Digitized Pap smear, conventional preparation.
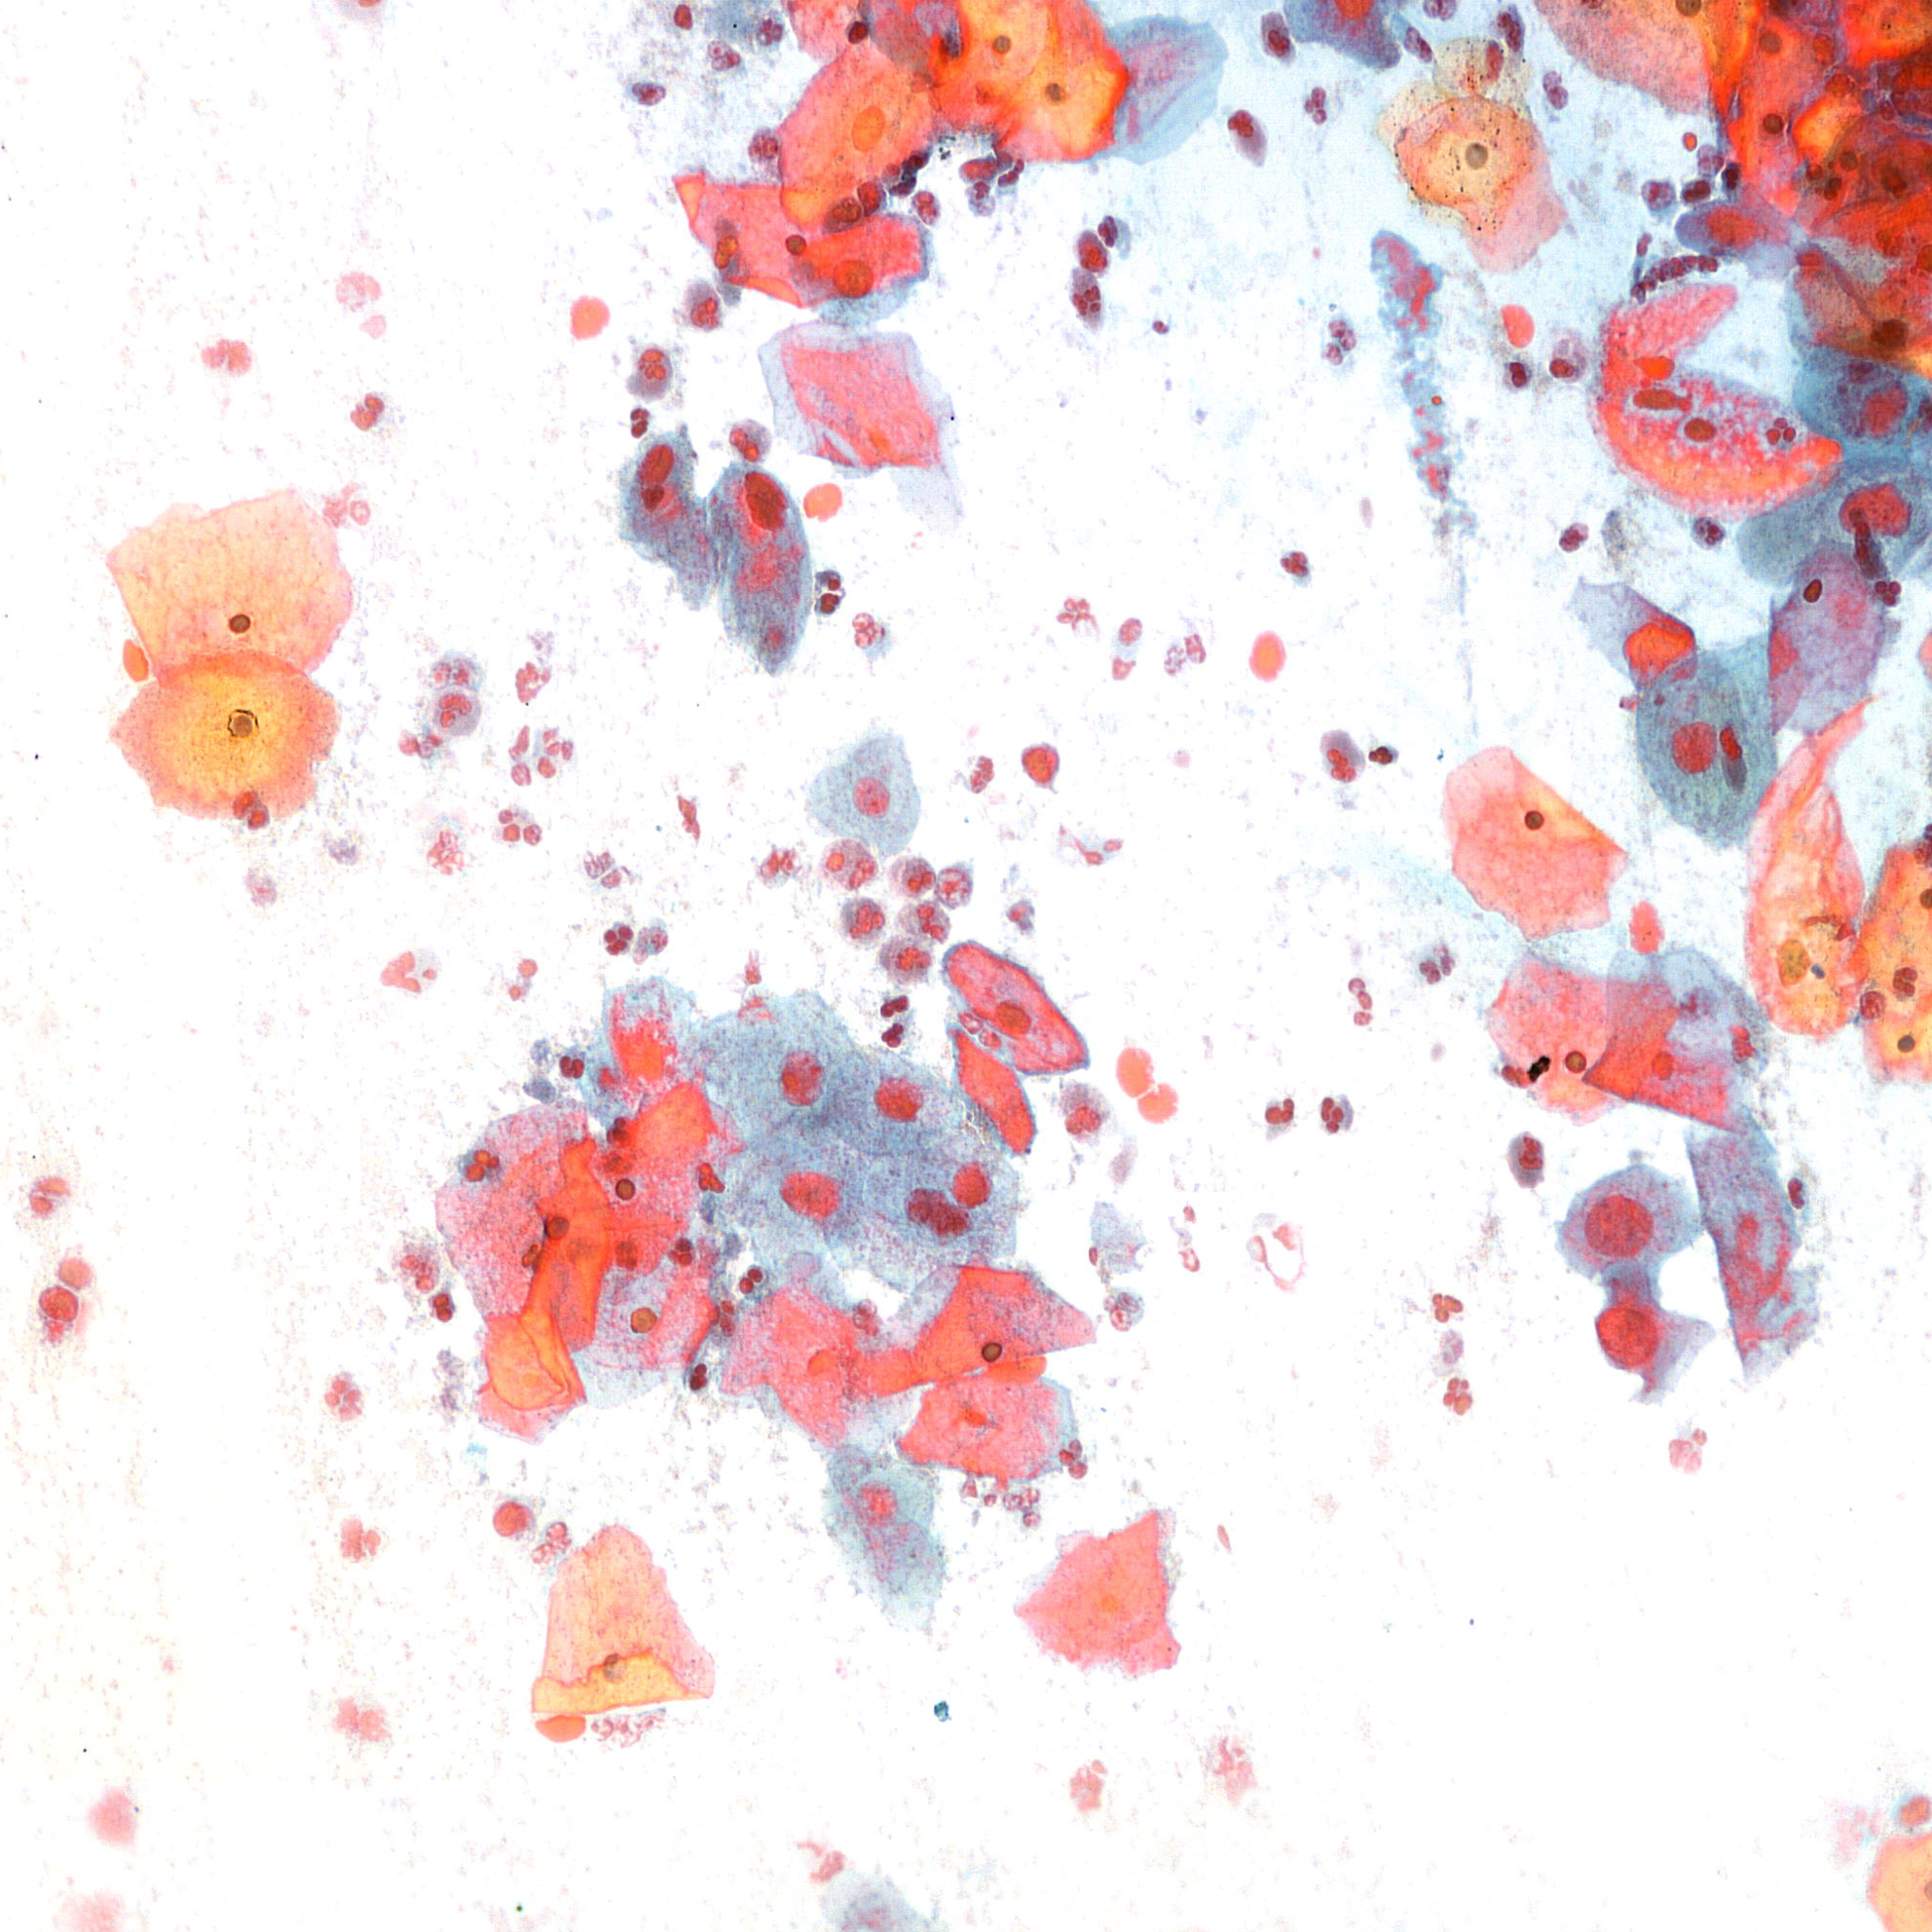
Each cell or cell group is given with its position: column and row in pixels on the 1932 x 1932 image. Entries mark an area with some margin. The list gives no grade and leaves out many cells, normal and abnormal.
Normal, NILM: column 812, row 195; column 232, row 667; column 1826, row 999; column 1013, row 1022; column 1616, row 1049
Not suitable for evaluation: column 854, row 412; column 751, row 578; column 35, row 1280; column 1104, row 1604; column 615, row 1639